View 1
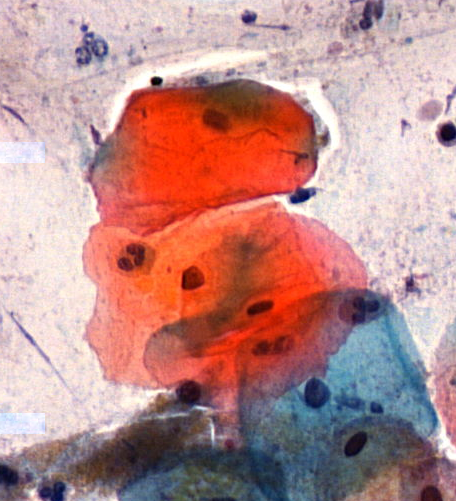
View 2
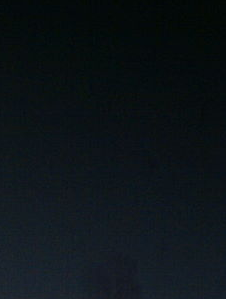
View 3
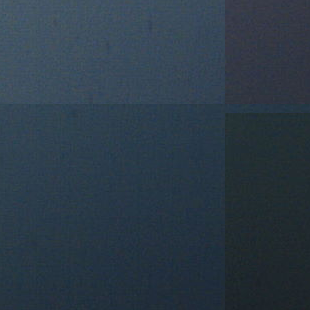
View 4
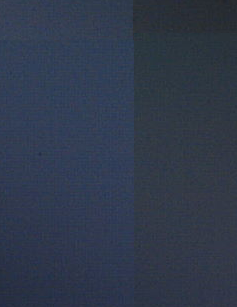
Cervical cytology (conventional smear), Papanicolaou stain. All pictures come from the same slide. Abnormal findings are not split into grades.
View 1: normal cells (NILM)
View 2: unsuitable for assessment
View 3: unsuitable for assessment
View 4: unsuitable for assessment